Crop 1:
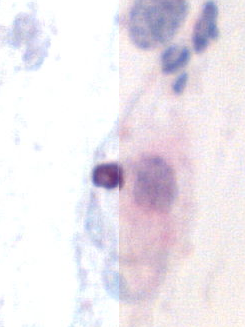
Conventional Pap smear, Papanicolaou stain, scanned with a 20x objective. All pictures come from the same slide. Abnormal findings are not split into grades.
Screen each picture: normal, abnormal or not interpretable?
Unsuitable for assessment.
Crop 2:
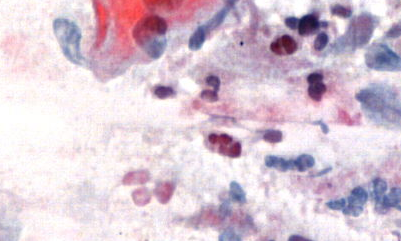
Read as unsuitable for assessment.
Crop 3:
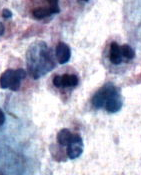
Unsuitable for assessment.
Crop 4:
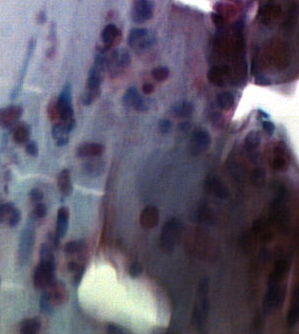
Classified as unsuitable for assessment.
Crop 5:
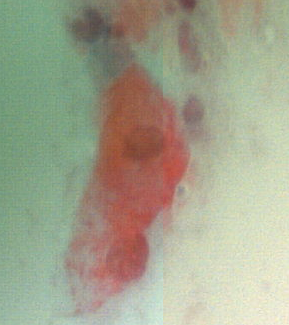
Seen here: unsuitable for assessment.
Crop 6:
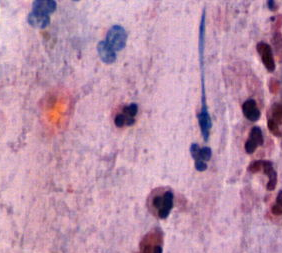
Classified as unsuitable for assessment.
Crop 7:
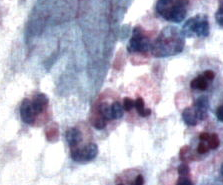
Interpretation: unsuitable for assessment.
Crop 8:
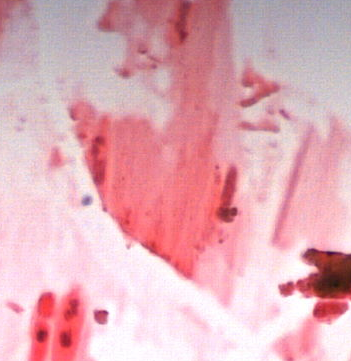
Interpretation: unsuitable for assessment.